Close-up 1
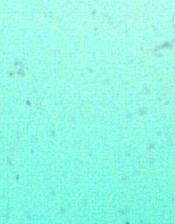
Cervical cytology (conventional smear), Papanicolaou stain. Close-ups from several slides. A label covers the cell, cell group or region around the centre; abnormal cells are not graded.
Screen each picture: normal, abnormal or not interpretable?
Seen here: unsuitable for assessment.
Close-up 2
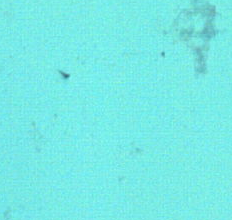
Unsuitable for assessment.
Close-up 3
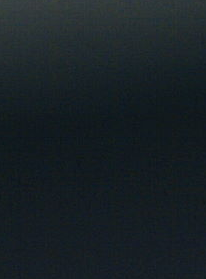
Unsuitable for assessment.
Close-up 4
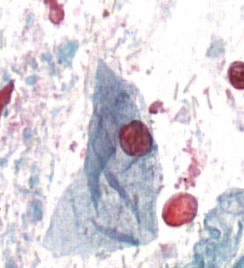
Read as normal, NILM.